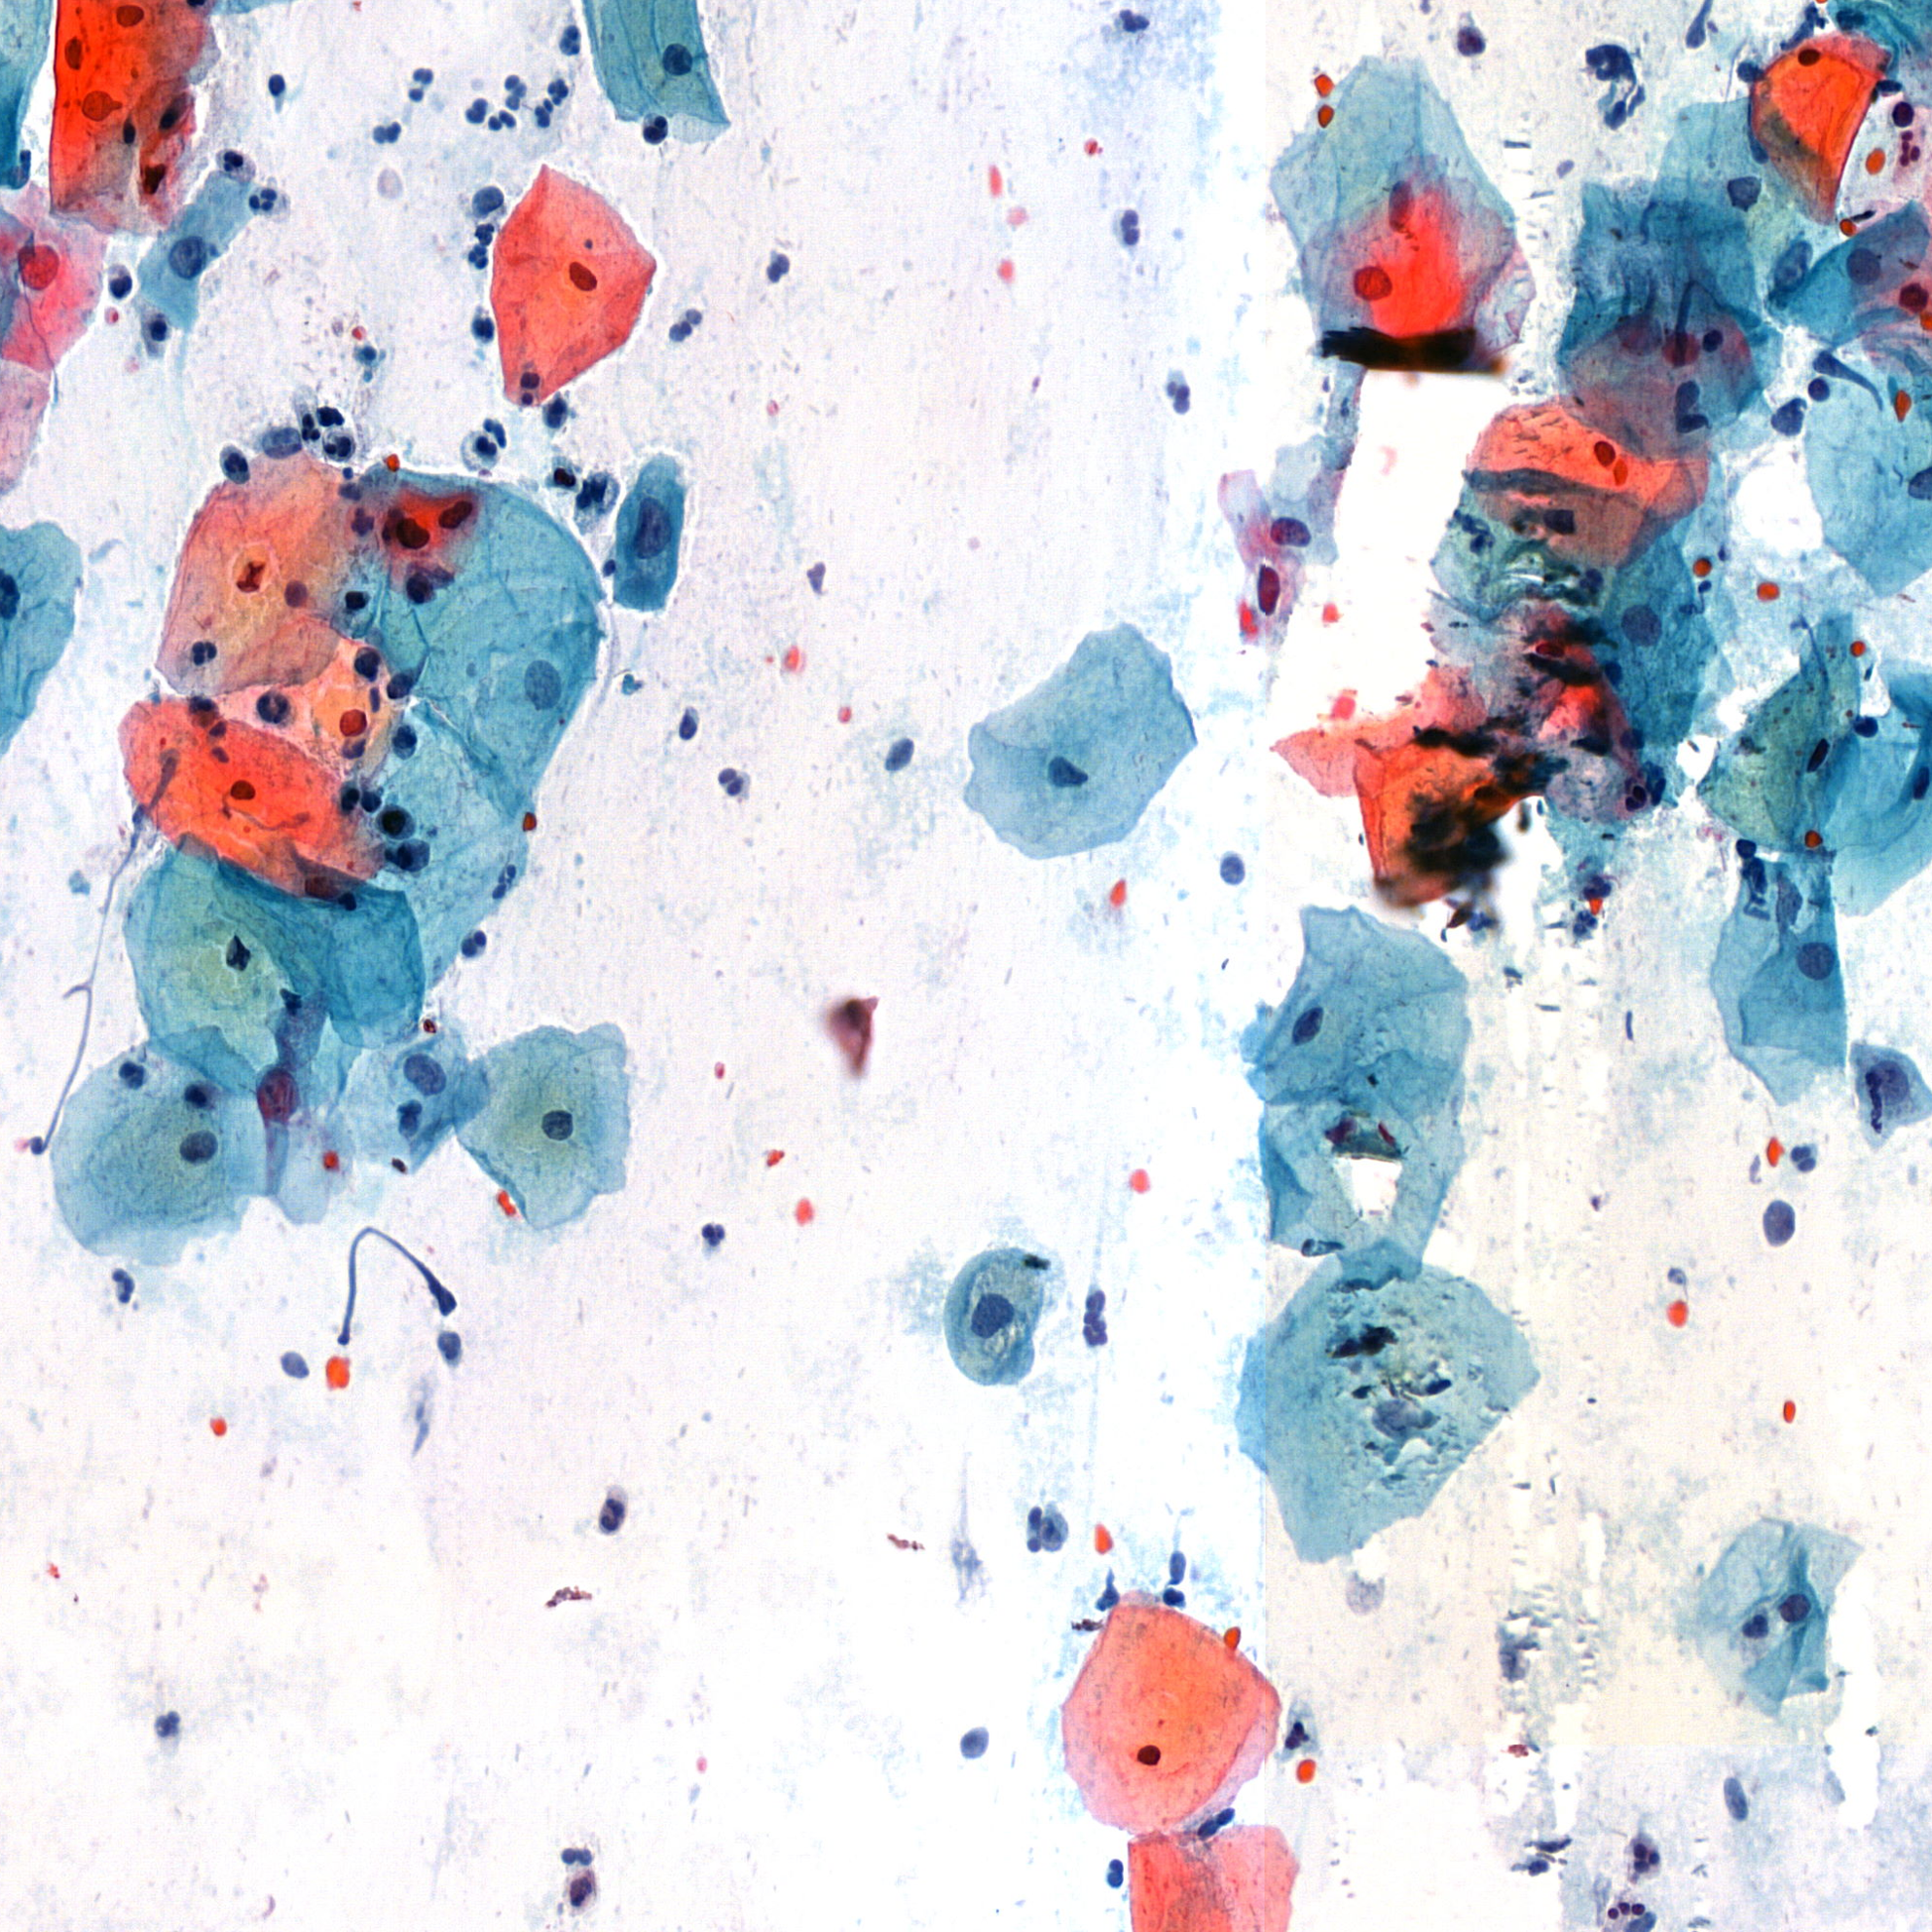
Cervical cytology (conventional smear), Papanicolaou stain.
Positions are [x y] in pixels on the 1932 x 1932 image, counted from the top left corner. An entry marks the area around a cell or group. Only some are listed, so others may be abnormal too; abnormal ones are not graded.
Abnormal epithelial cells: [1002 1317]
No epithelial abnormality (NILM): [655 67]; [1080 743]; [1760 1613]; [1164 1730]